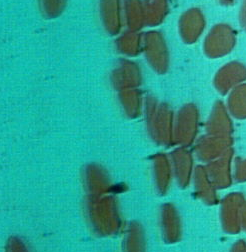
Digitized Pap smear, conventional preparation.
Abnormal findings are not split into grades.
Classified as unsuitable for assessment.